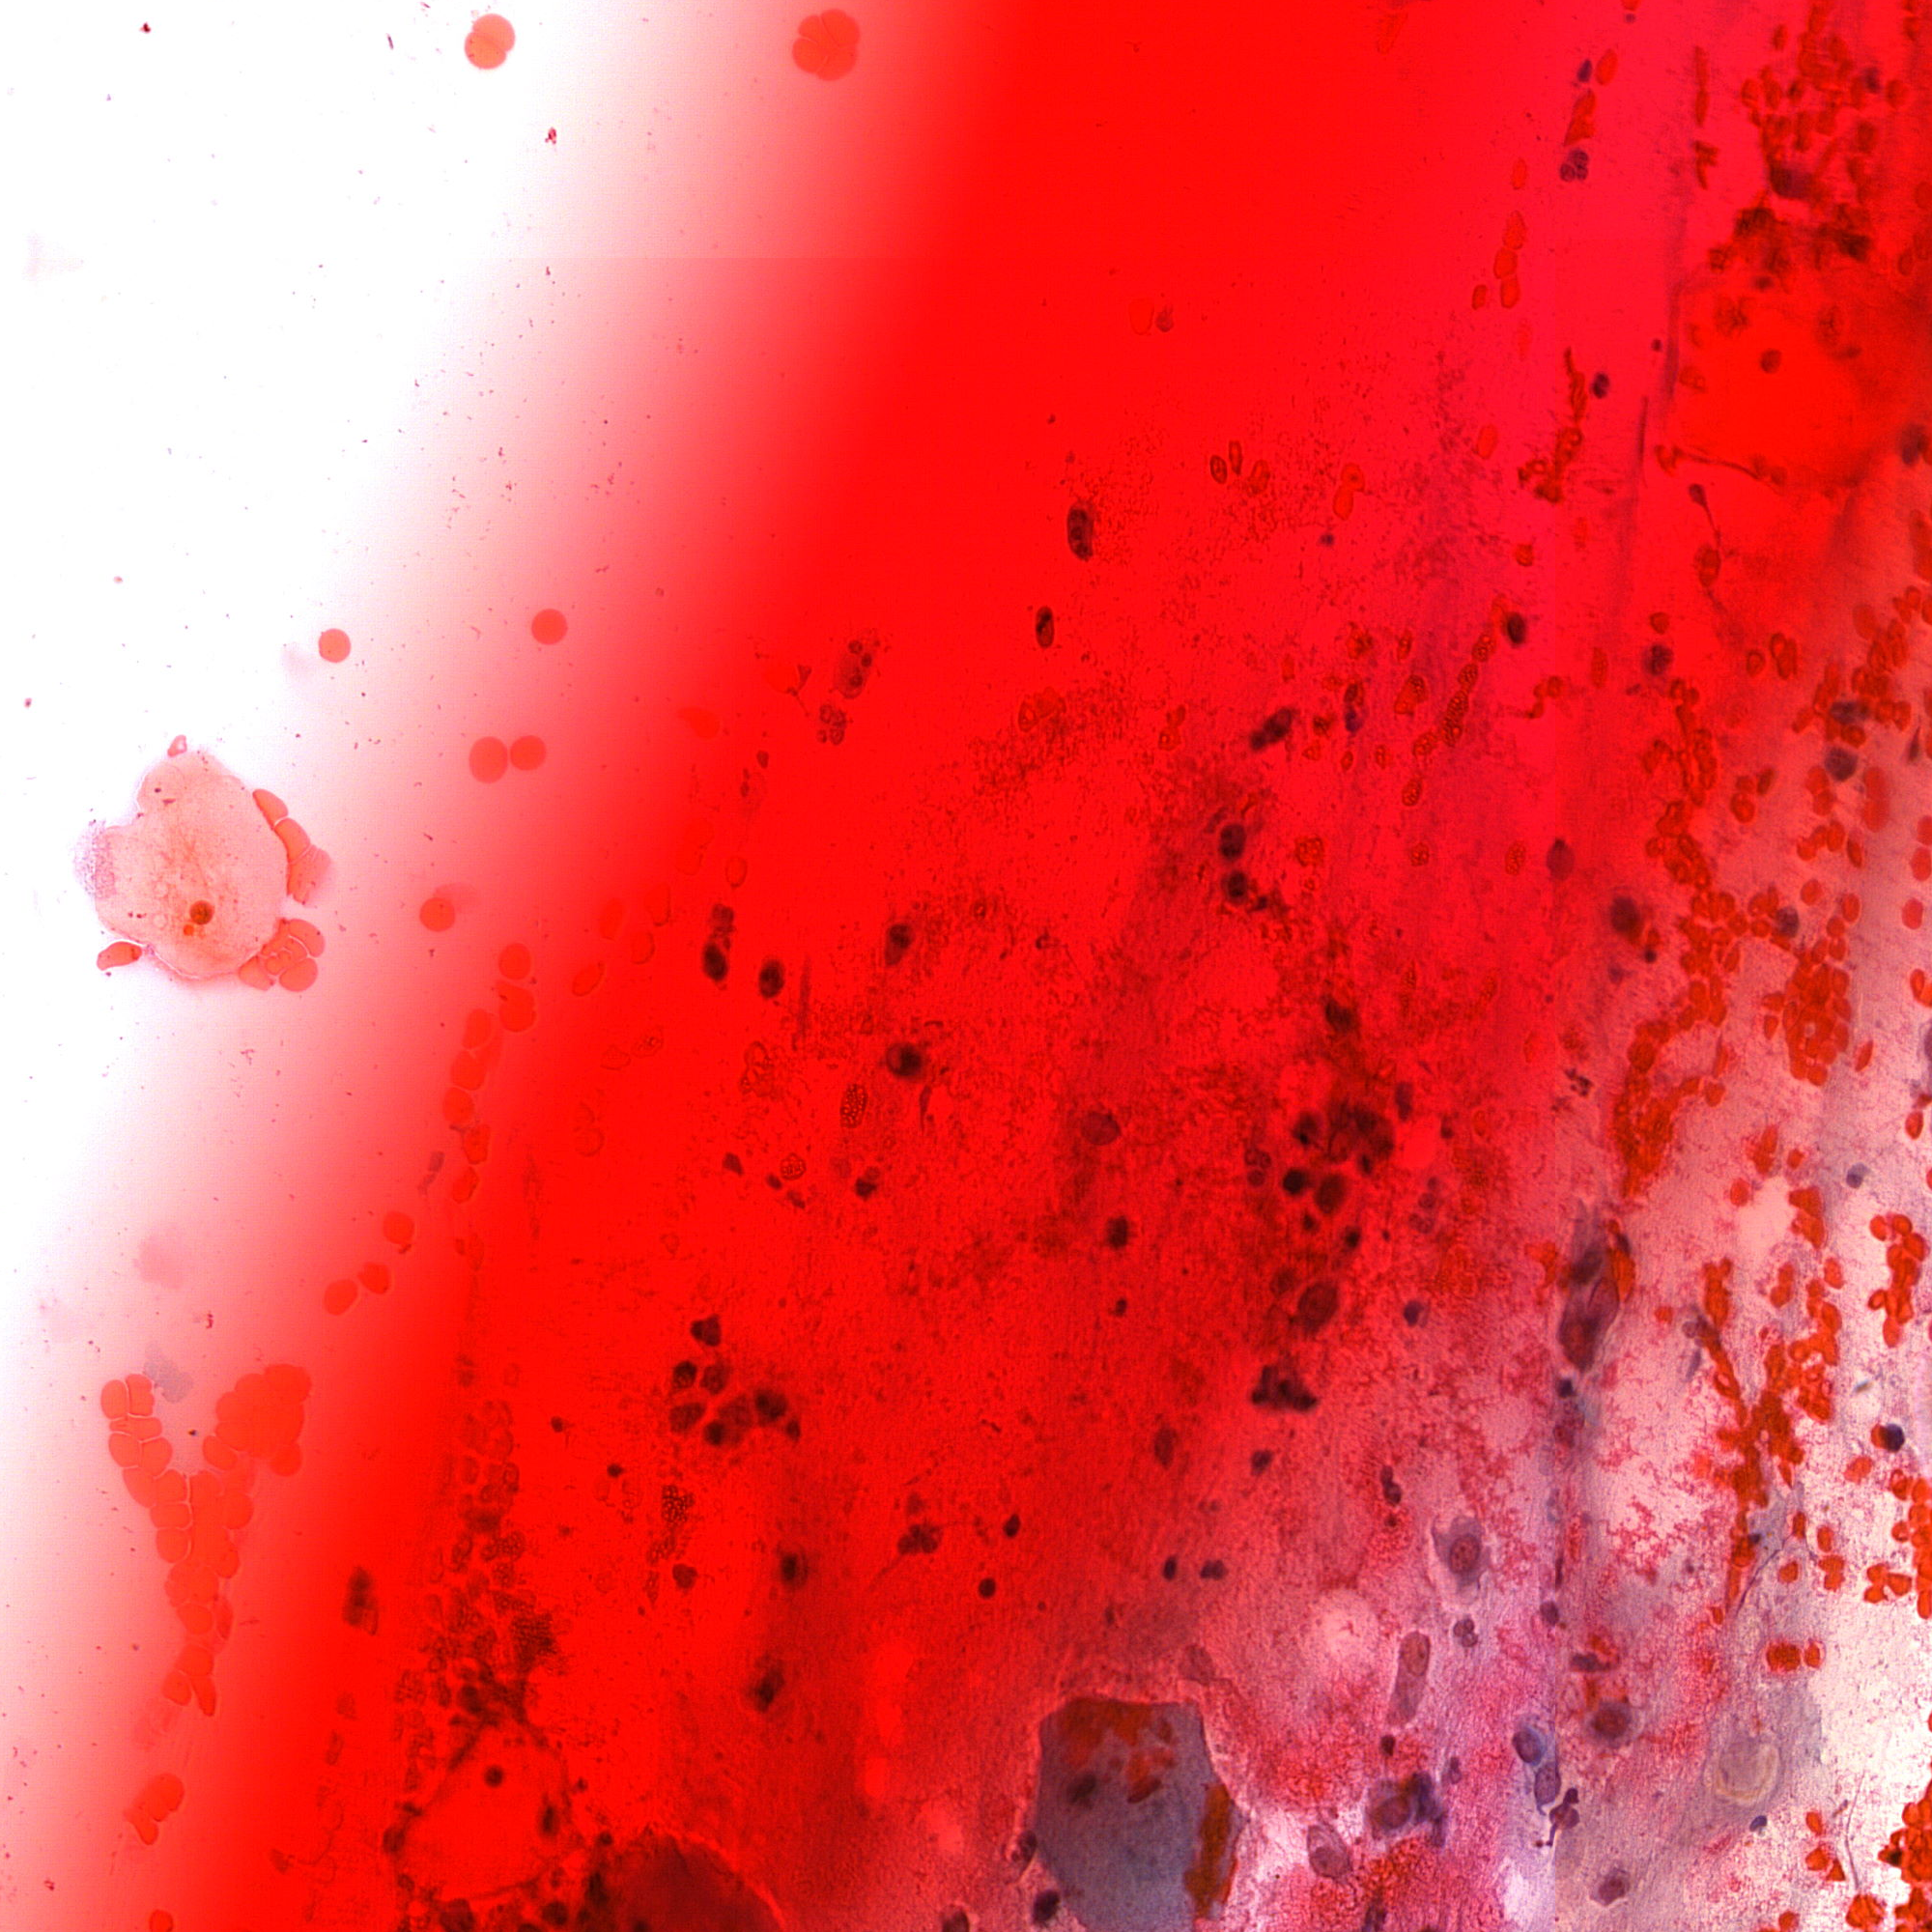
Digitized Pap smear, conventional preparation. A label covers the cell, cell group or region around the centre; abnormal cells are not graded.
Screening result: normal, NILM